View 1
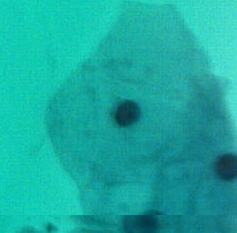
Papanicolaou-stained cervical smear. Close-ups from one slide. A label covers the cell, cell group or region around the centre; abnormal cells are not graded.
{"screening_result": "normal cells (NILM)"}
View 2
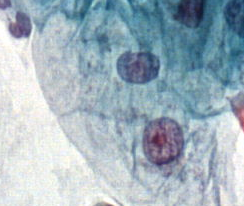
{"screening_result": "abnormal cells (epithelial cell abnormality)"}
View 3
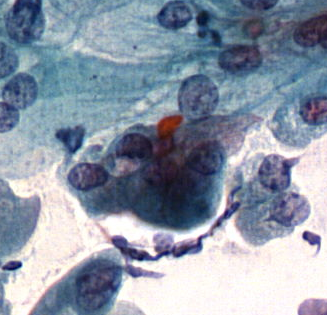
{"screening_result": "abnormal cells (epithelial cell abnormality)"}